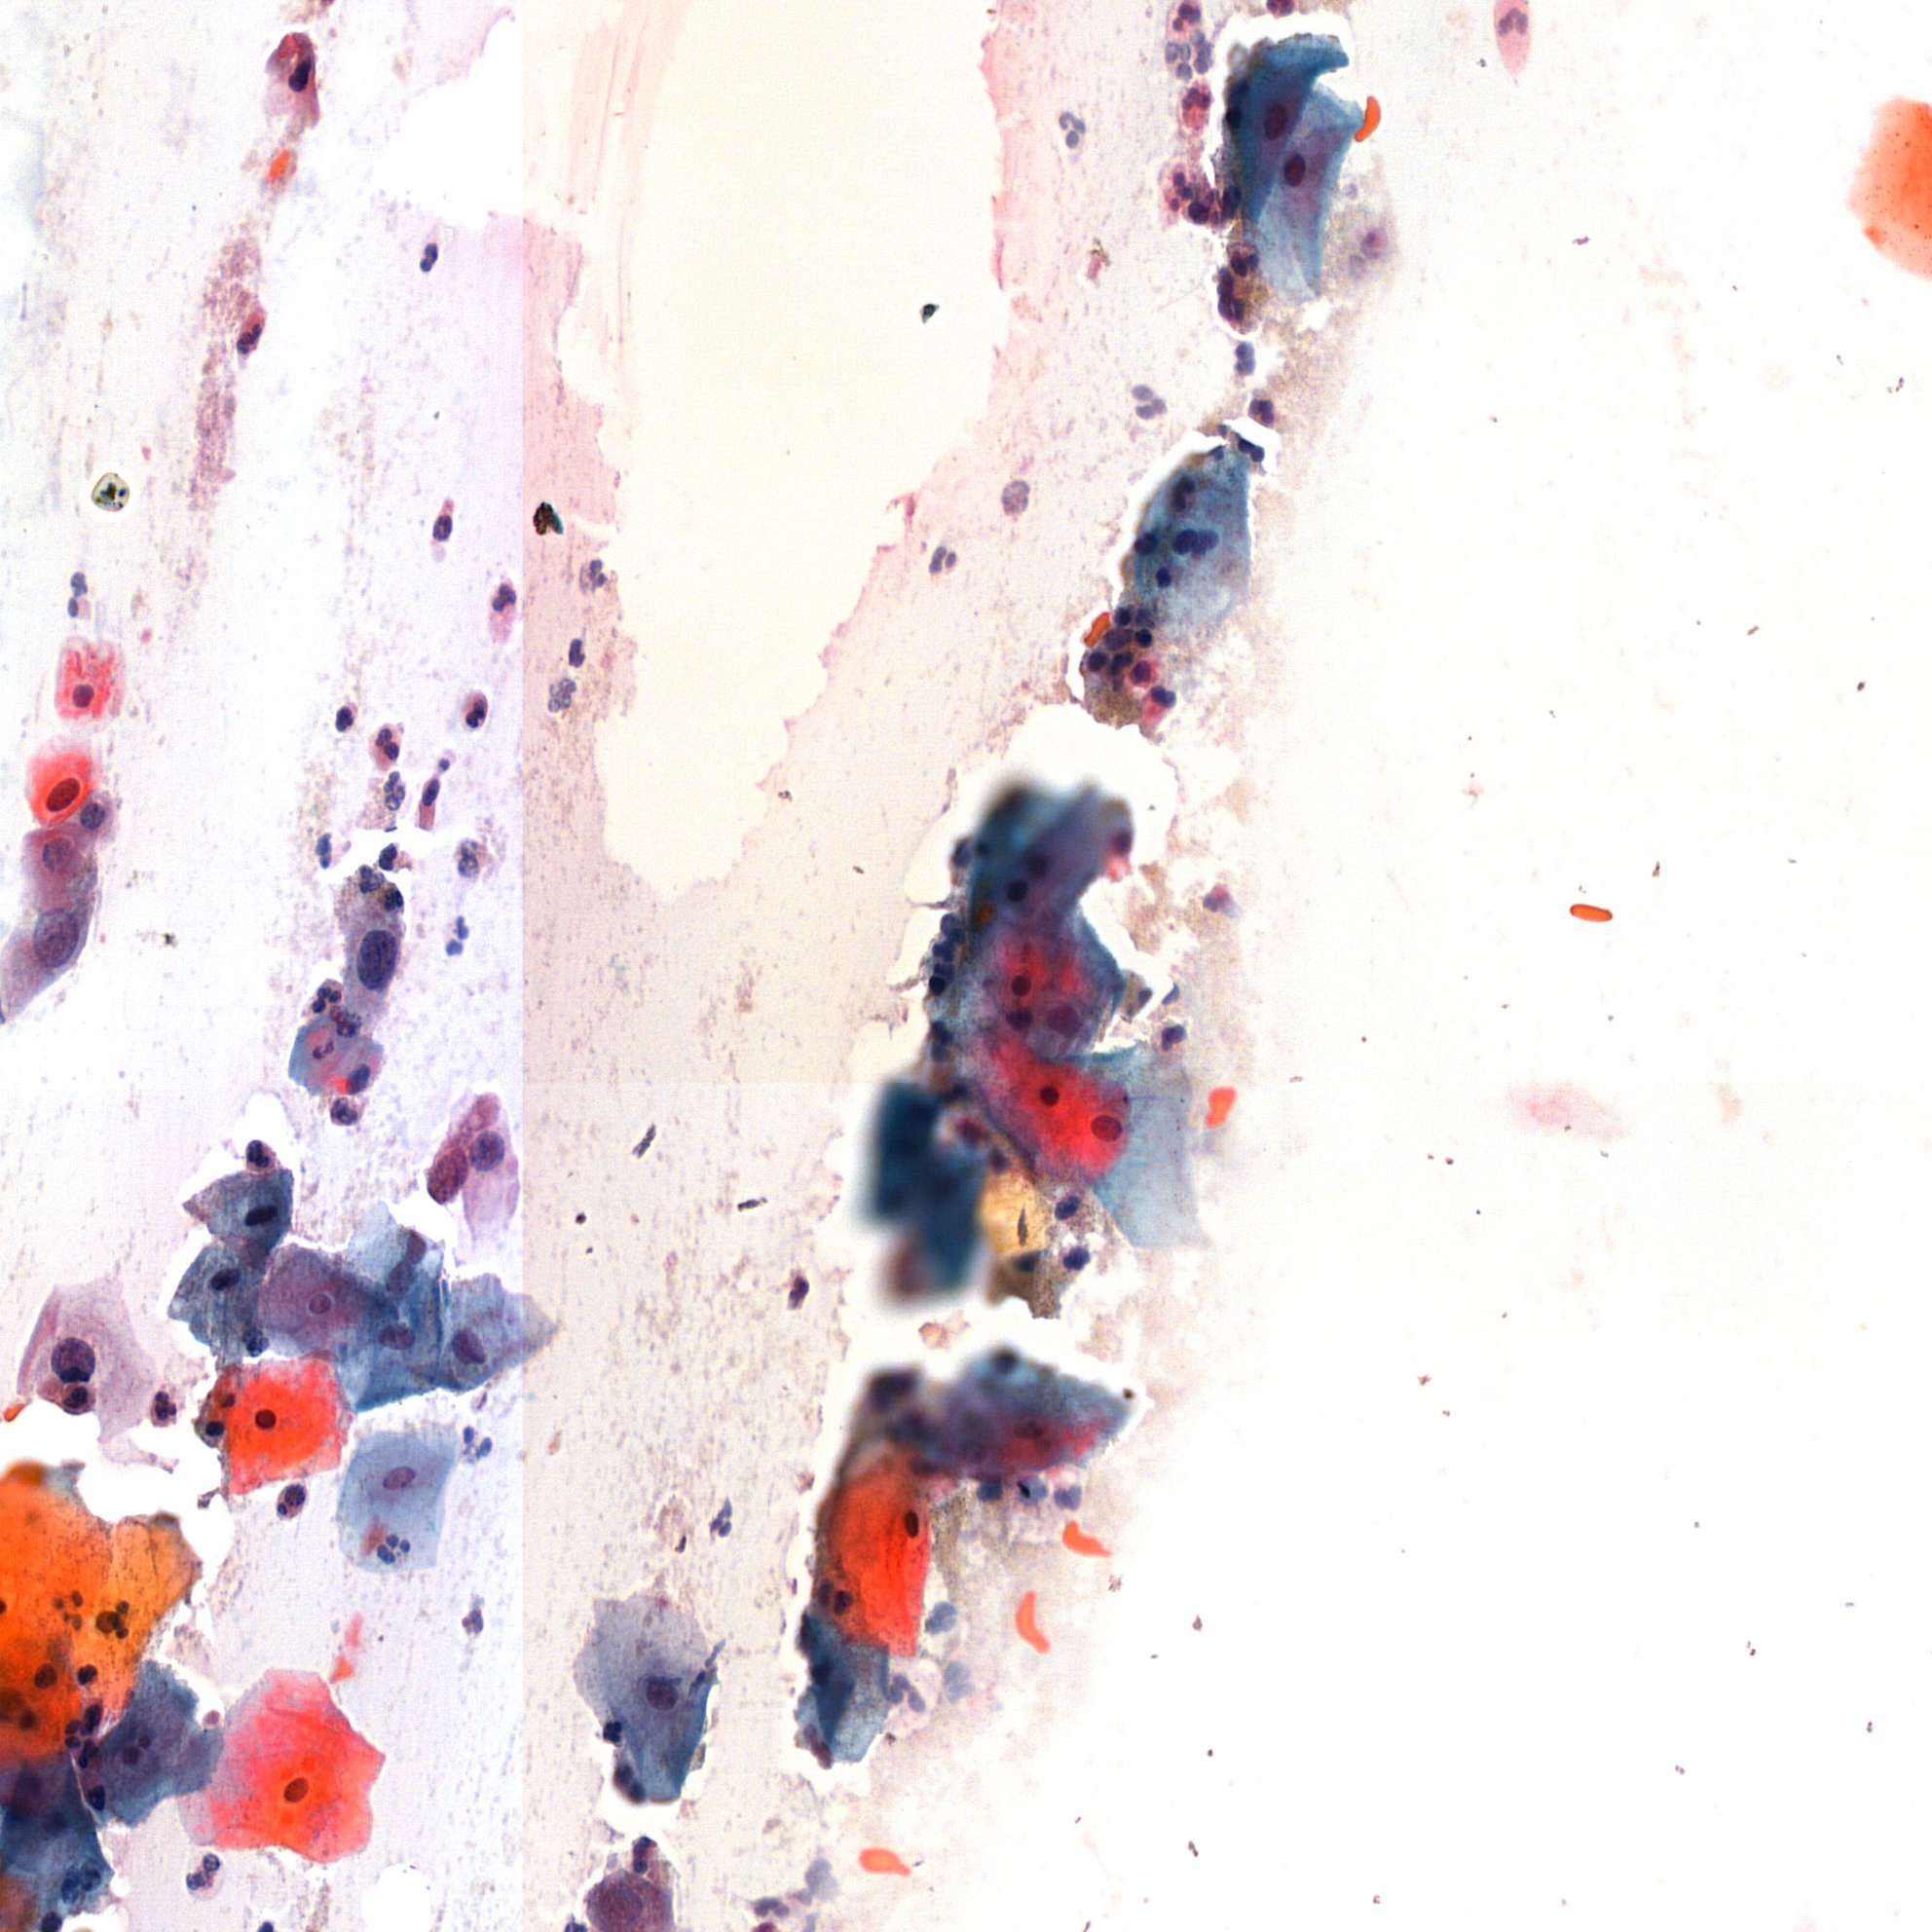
Papanicolaou-stained cervical smear.
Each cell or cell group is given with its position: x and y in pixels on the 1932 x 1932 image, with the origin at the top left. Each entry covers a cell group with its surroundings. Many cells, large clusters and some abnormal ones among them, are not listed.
Abnormal epithelial cells: x=55, y=824
Normal, NILM: x=1284, y=128; x=1059, y=1123; x=210, y=1292; x=114, y=1653; x=854, y=1707; x=650, y=1722; x=269, y=1773